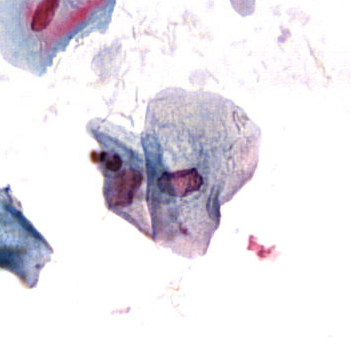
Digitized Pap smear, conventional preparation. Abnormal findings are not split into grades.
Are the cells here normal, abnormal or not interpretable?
Negative for intraepithelial lesion or malignancy (NILM).